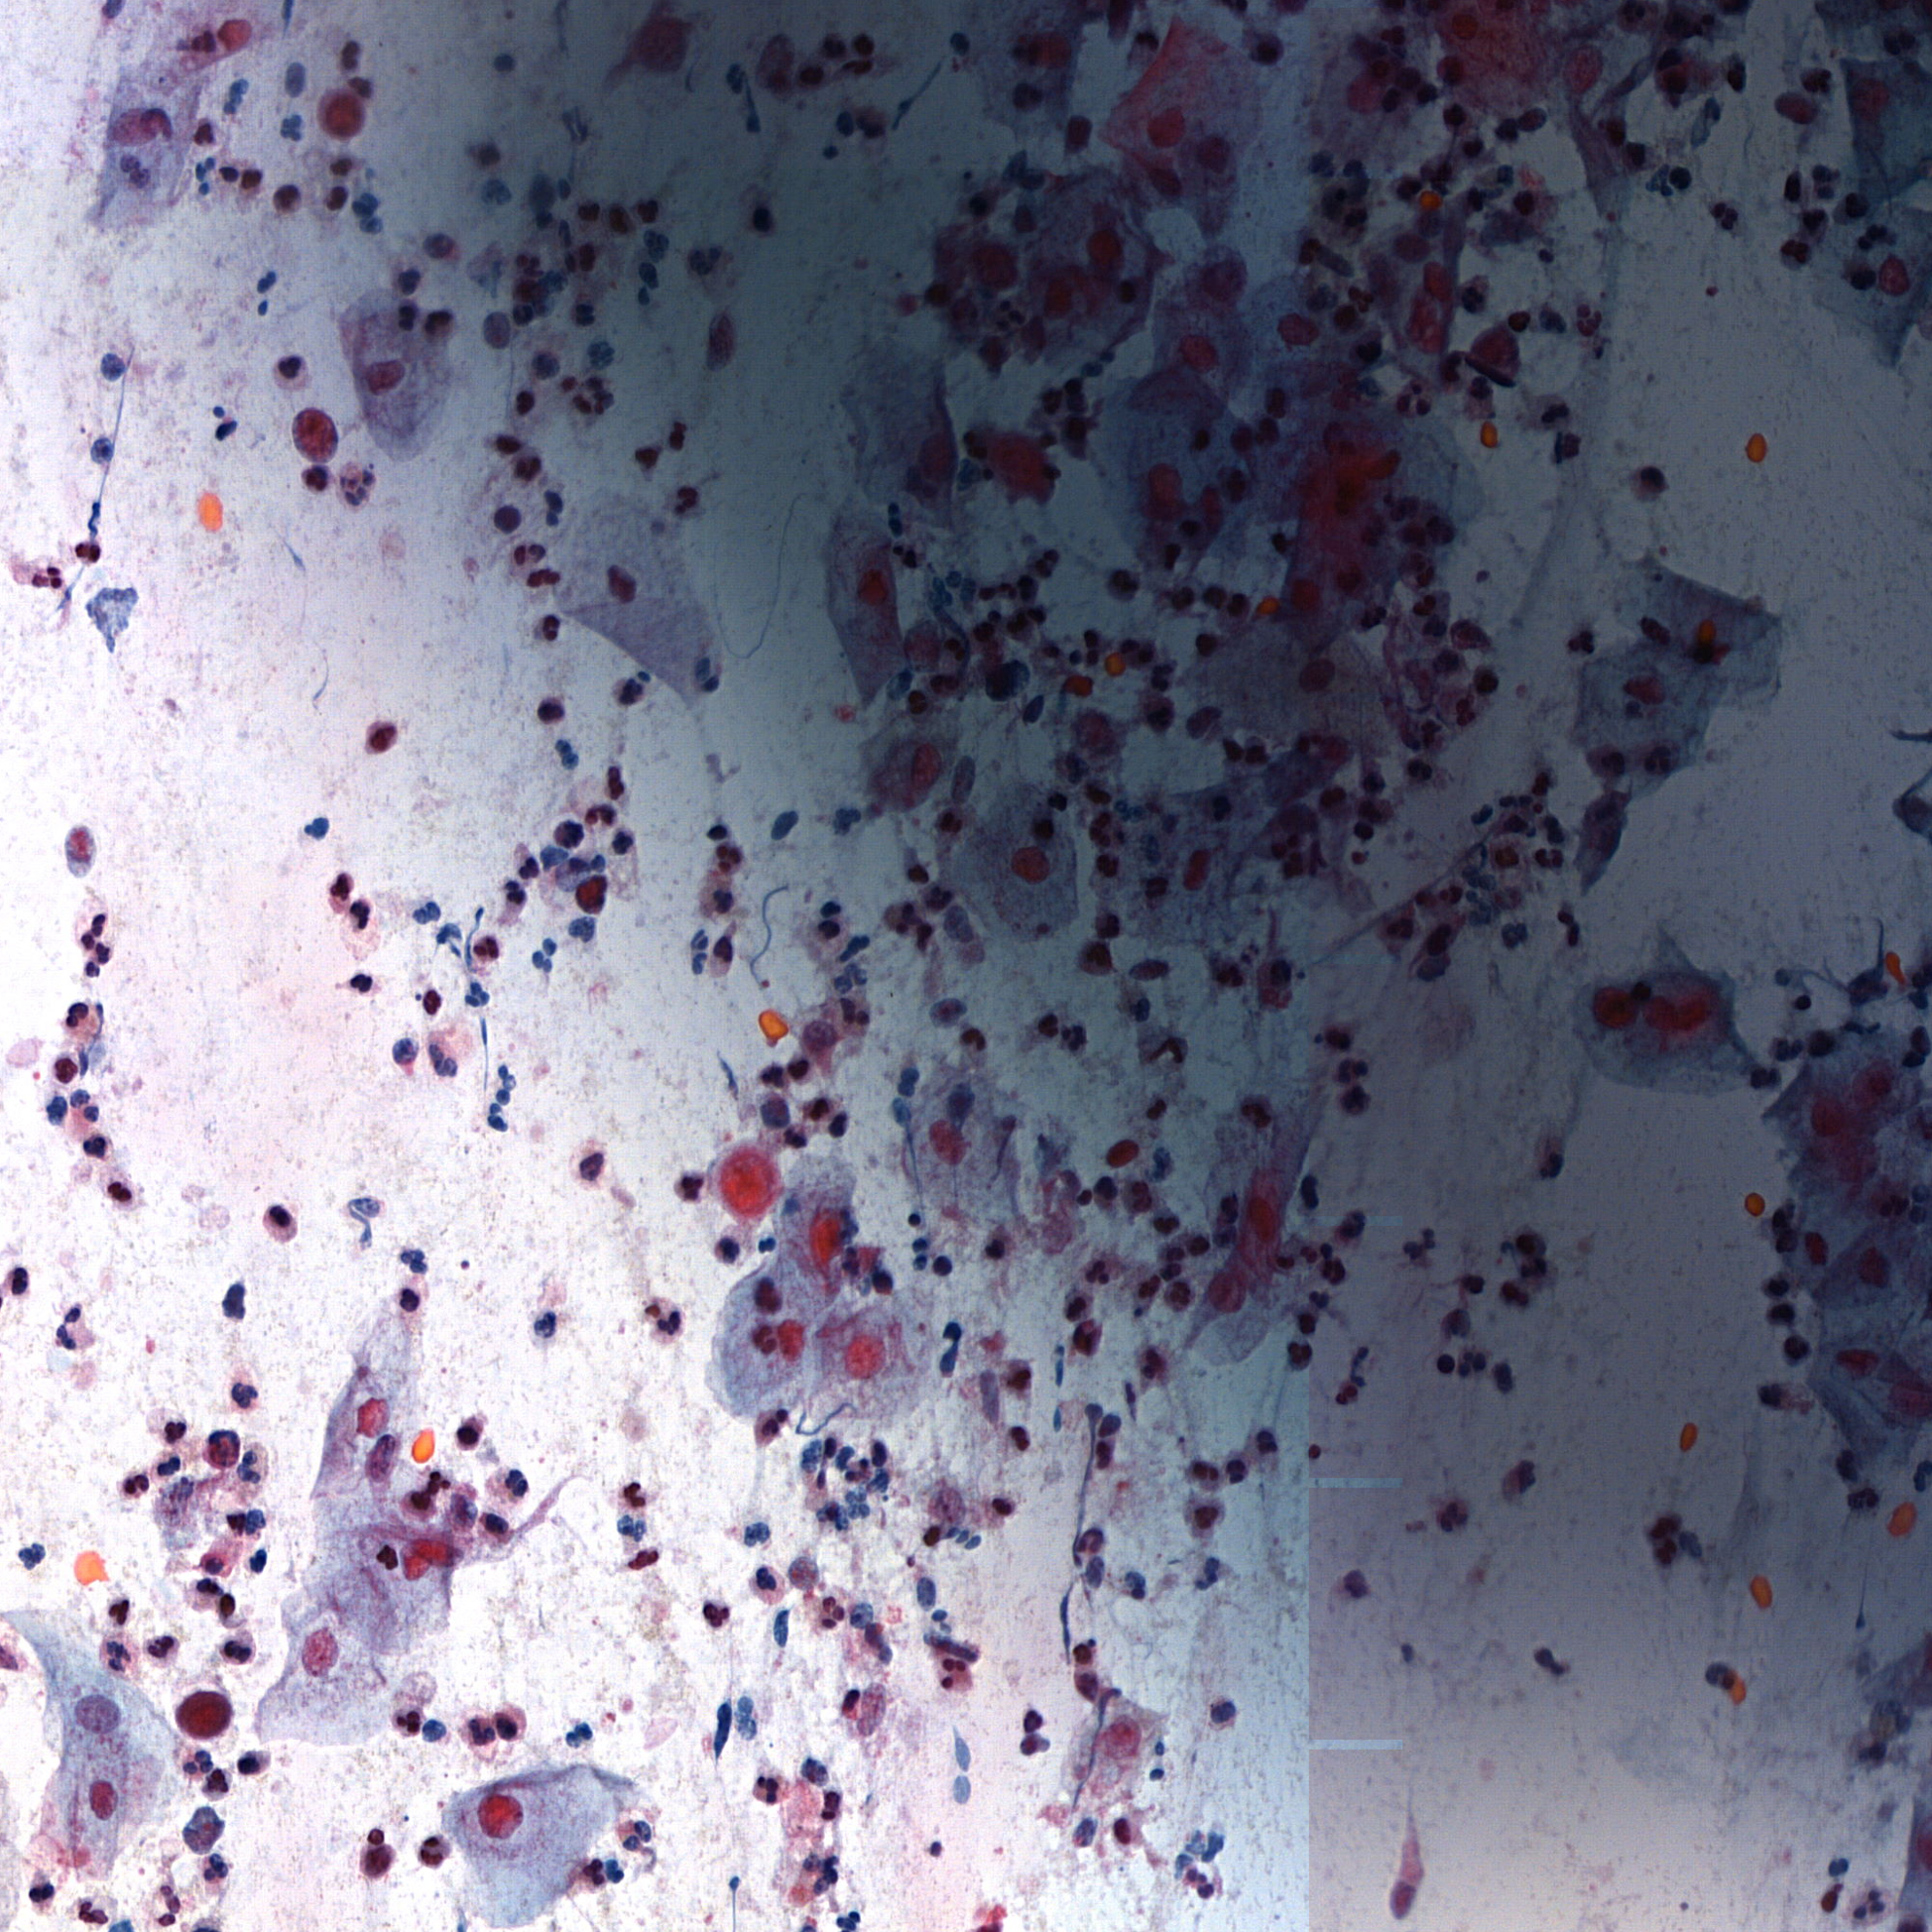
Conventional Pap smear, Papanicolaou stain, scanned with a 20x objective.
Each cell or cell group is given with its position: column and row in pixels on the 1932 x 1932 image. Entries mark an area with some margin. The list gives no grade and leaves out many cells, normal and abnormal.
Abnormal epithelial cells: column 533, row 1830
No epithelial abnormality (NILM): column 413, row 395; column 689, row 545; column 400, row 1542
Unsuitable for assessment: column 1026, row 937; column 764, row 1079; column 1394, row 1362; column 180, row 1500